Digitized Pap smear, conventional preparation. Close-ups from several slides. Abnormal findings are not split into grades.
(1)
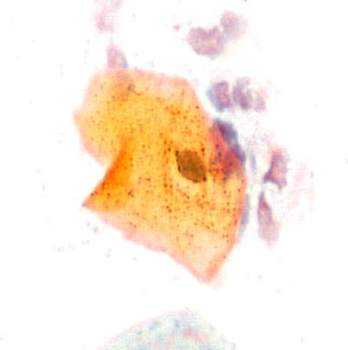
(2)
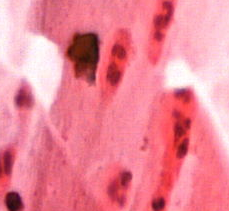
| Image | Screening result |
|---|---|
| 1 | no epithelial abnormality (NILM) |
| 2 | not suitable for evaluation |